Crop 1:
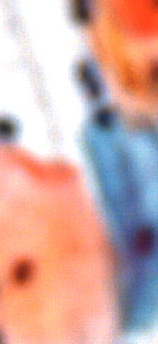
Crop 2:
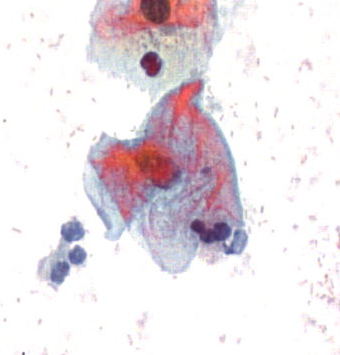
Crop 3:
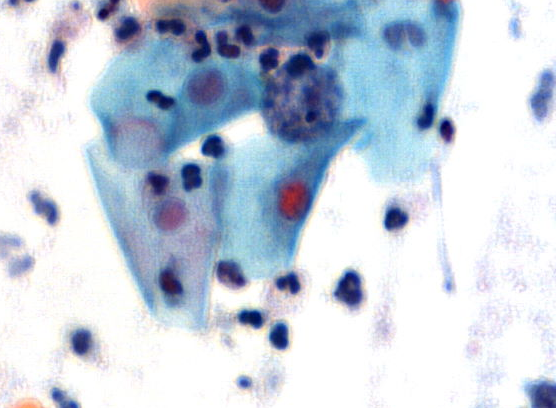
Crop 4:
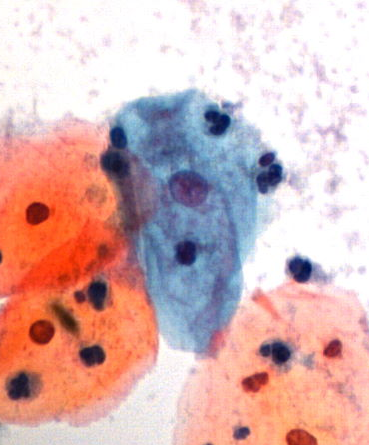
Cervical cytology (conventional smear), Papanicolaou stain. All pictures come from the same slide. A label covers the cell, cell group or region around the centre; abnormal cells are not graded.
{"crop_1": "not interpretable", "crop_2": "normal cells (NILM)", "crop_3": "not interpretable", "crop_4": "normal cells (NILM)"}